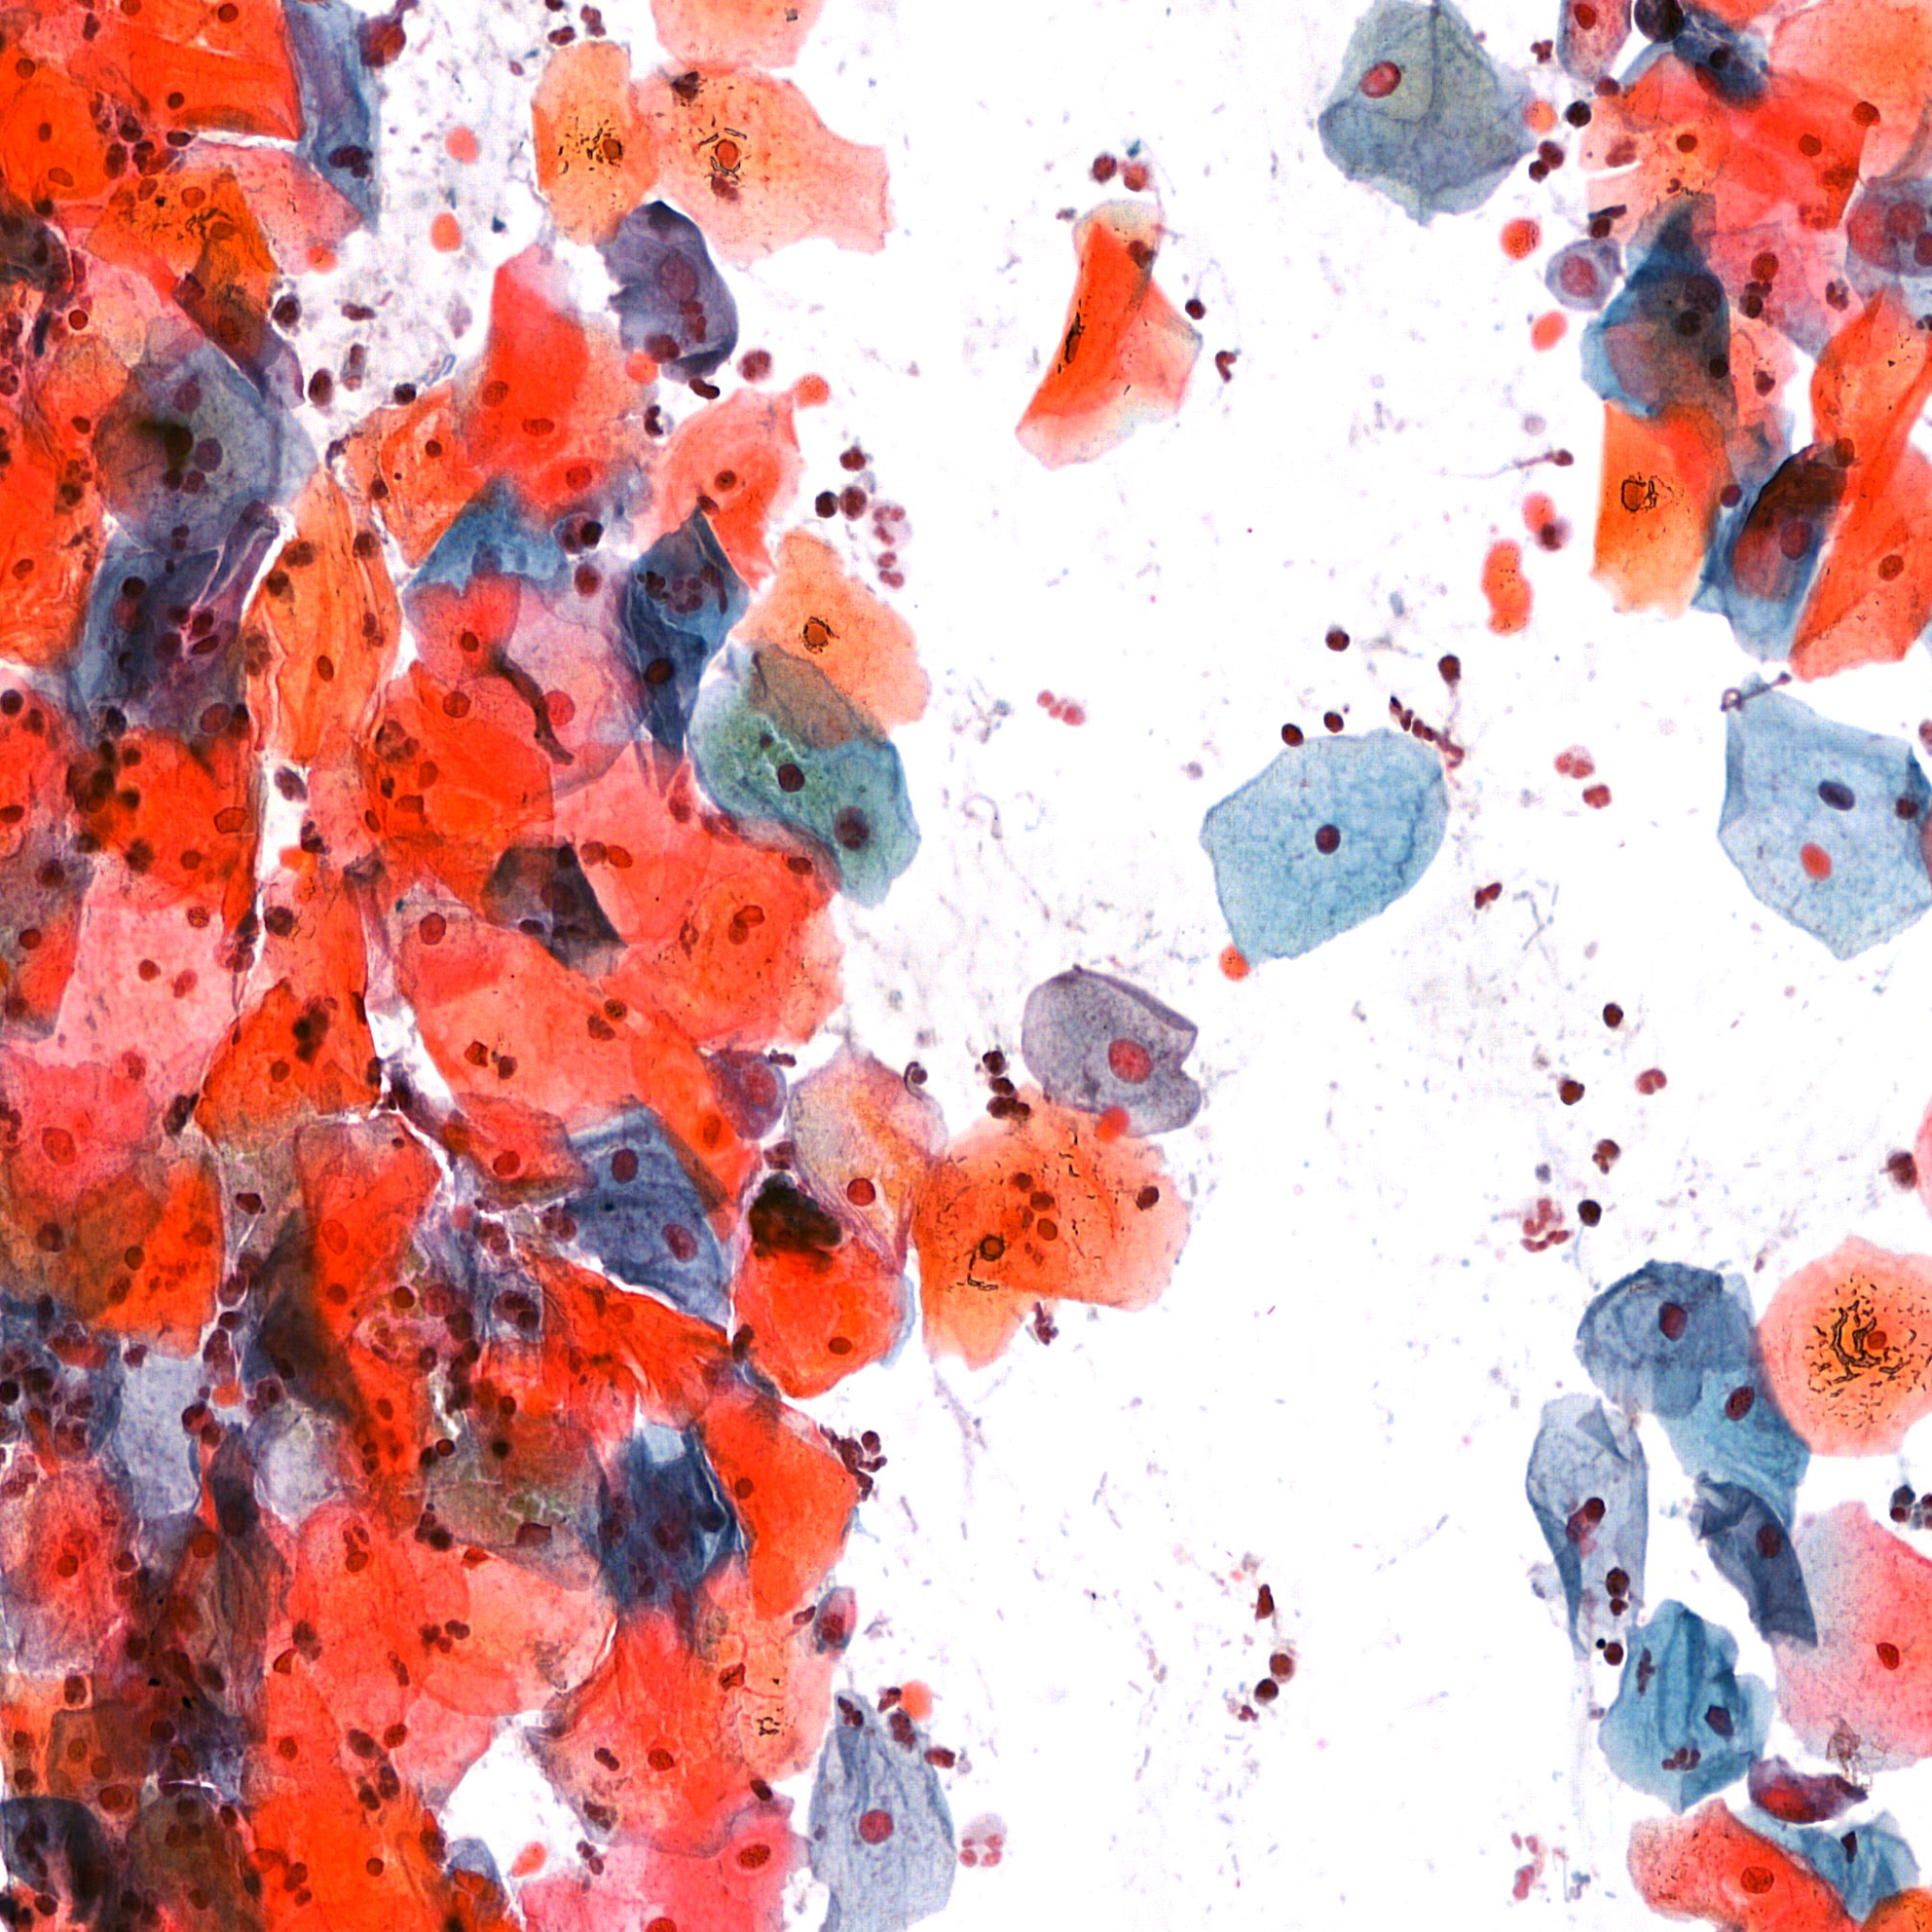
Digitized Pap smear, conventional preparation.
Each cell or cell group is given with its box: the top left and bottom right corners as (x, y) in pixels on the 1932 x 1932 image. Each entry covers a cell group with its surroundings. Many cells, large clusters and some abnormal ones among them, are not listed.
Normal, NILM: (1229, 0), (1625, 307); (1632, 596), (1932, 1042); (714, 1625), (1049, 1932)